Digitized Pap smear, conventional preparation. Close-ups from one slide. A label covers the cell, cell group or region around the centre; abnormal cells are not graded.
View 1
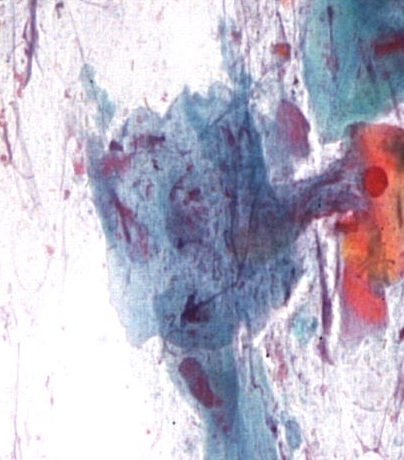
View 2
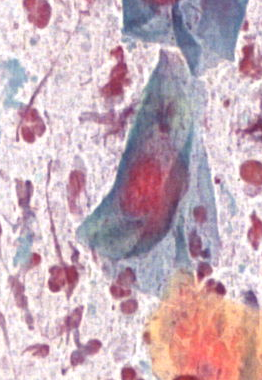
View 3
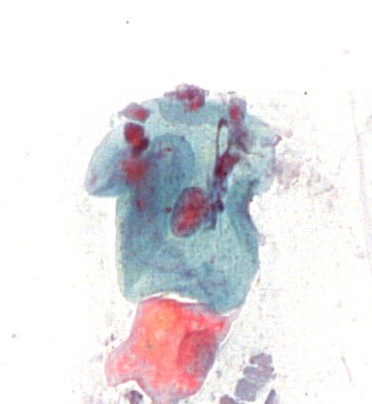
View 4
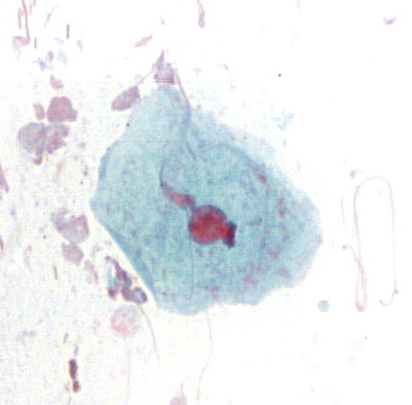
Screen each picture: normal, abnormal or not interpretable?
View 1: no epithelial abnormality (NILM)
View 2: abnormal cells (epithelial cell abnormality)
View 3: no epithelial abnormality (NILM)
View 4: no epithelial abnormality (NILM)